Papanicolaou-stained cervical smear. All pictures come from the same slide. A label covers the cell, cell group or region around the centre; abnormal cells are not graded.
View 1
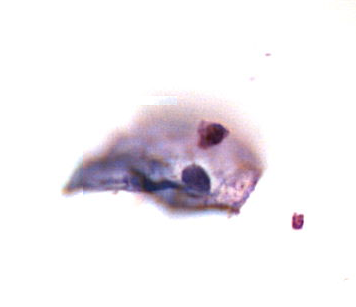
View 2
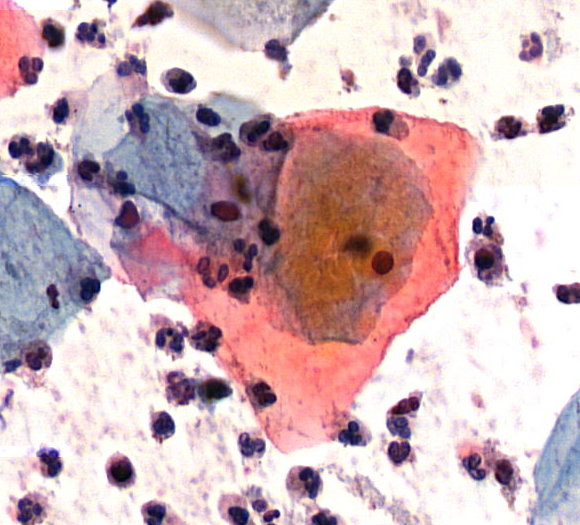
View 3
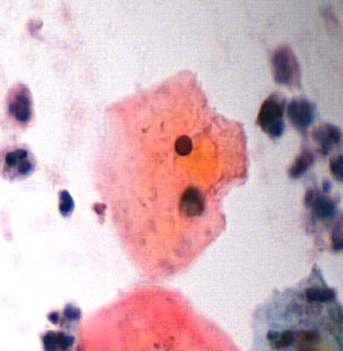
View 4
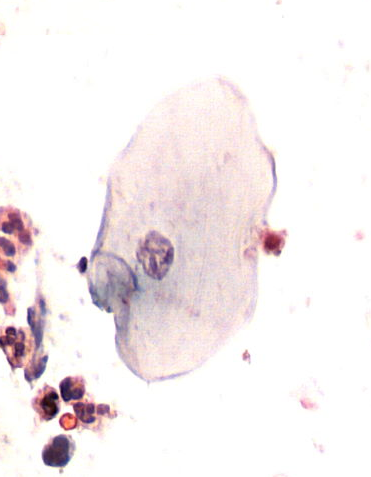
View 1: normal cells (NILM)
View 2: normal cells (NILM)
View 3: normal cells (NILM)
View 4: normal cells (NILM)